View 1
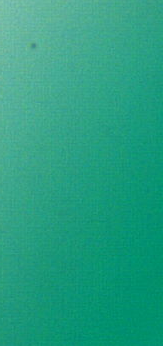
Cervical cytology (conventional smear), Papanicolaou stain.
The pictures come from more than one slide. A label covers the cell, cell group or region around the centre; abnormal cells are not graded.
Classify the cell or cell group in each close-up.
Read as unsuitable for assessment.
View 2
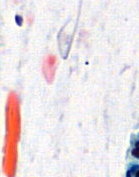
Read as unsuitable for assessment.
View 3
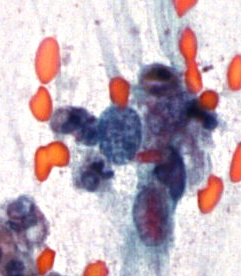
Classified as abnormal cells (epithelial cell abnormality).
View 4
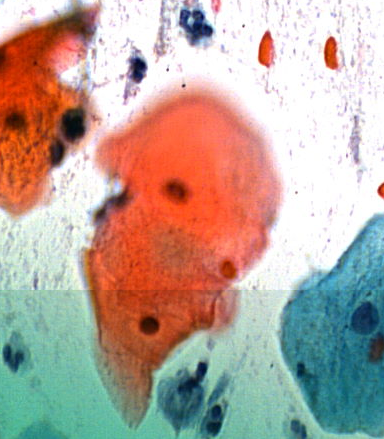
Unsuitable for assessment.
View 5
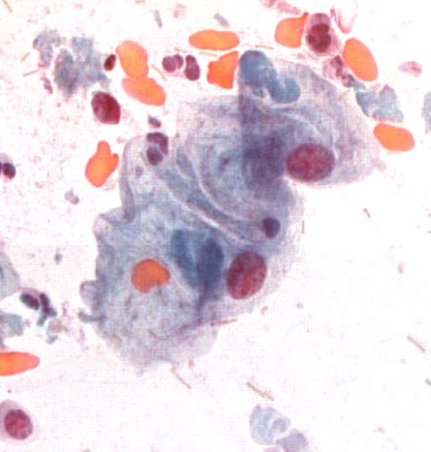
Interpretation: normal cells (NILM).
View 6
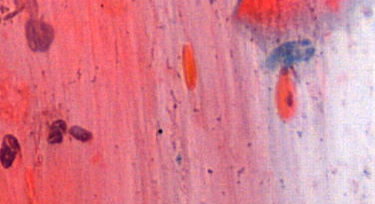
Seen here: unsuitable for assessment.